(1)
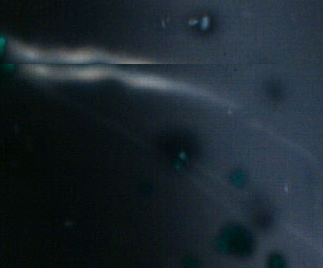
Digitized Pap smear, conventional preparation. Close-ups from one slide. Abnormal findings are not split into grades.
Interpretation: unsuitable for assessment.
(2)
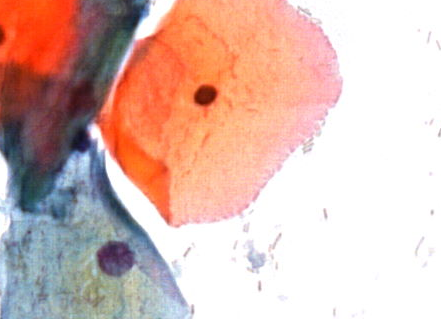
Normal cells (NILM).